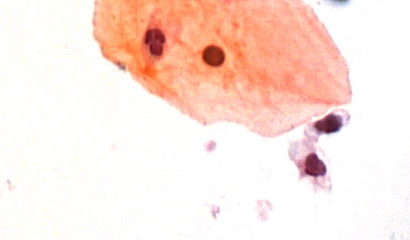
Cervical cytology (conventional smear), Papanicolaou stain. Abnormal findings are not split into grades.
Classified as normal, NILM.